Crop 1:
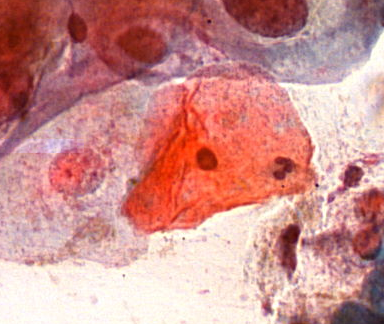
Cervical cytology (conventional smear), Papanicolaou stain.
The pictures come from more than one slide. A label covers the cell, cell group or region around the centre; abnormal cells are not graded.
Screening result: abnormal cells (epithelial cell abnormality)
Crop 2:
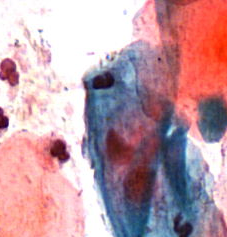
Screening result: no epithelial abnormality (NILM)
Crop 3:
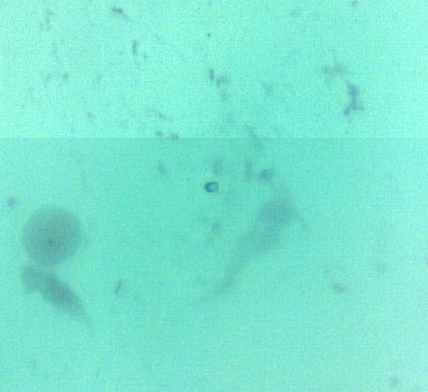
Screening result: not suitable for evaluation
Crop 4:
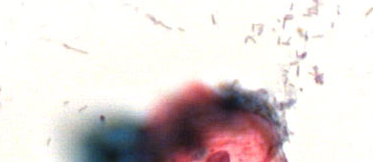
Screening result: not suitable for evaluation
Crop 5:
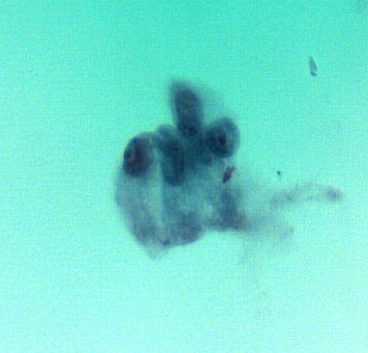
Screening result: no epithelial abnormality (NILM)
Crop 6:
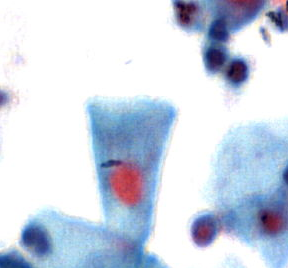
Screening result: no epithelial abnormality (NILM)